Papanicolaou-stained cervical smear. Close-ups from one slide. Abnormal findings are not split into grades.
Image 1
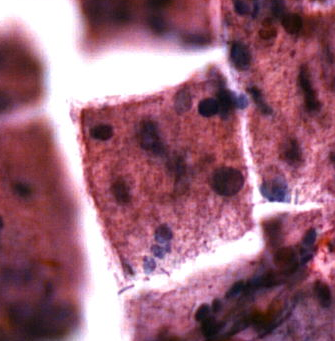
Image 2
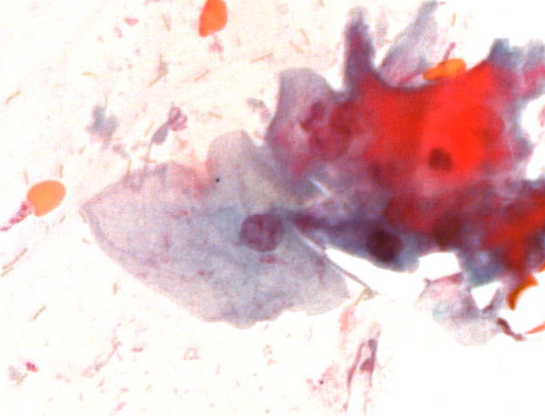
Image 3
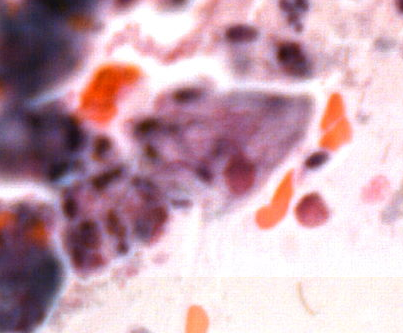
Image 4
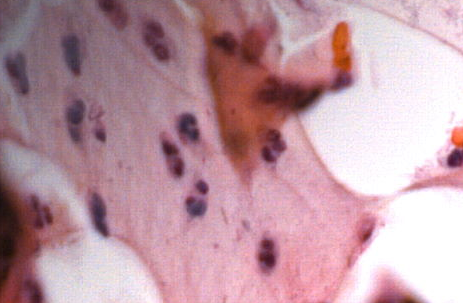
Image 1: not suitable for evaluation
Image 2: not suitable for evaluation
Image 3: not suitable for evaluation
Image 4: not suitable for evaluation